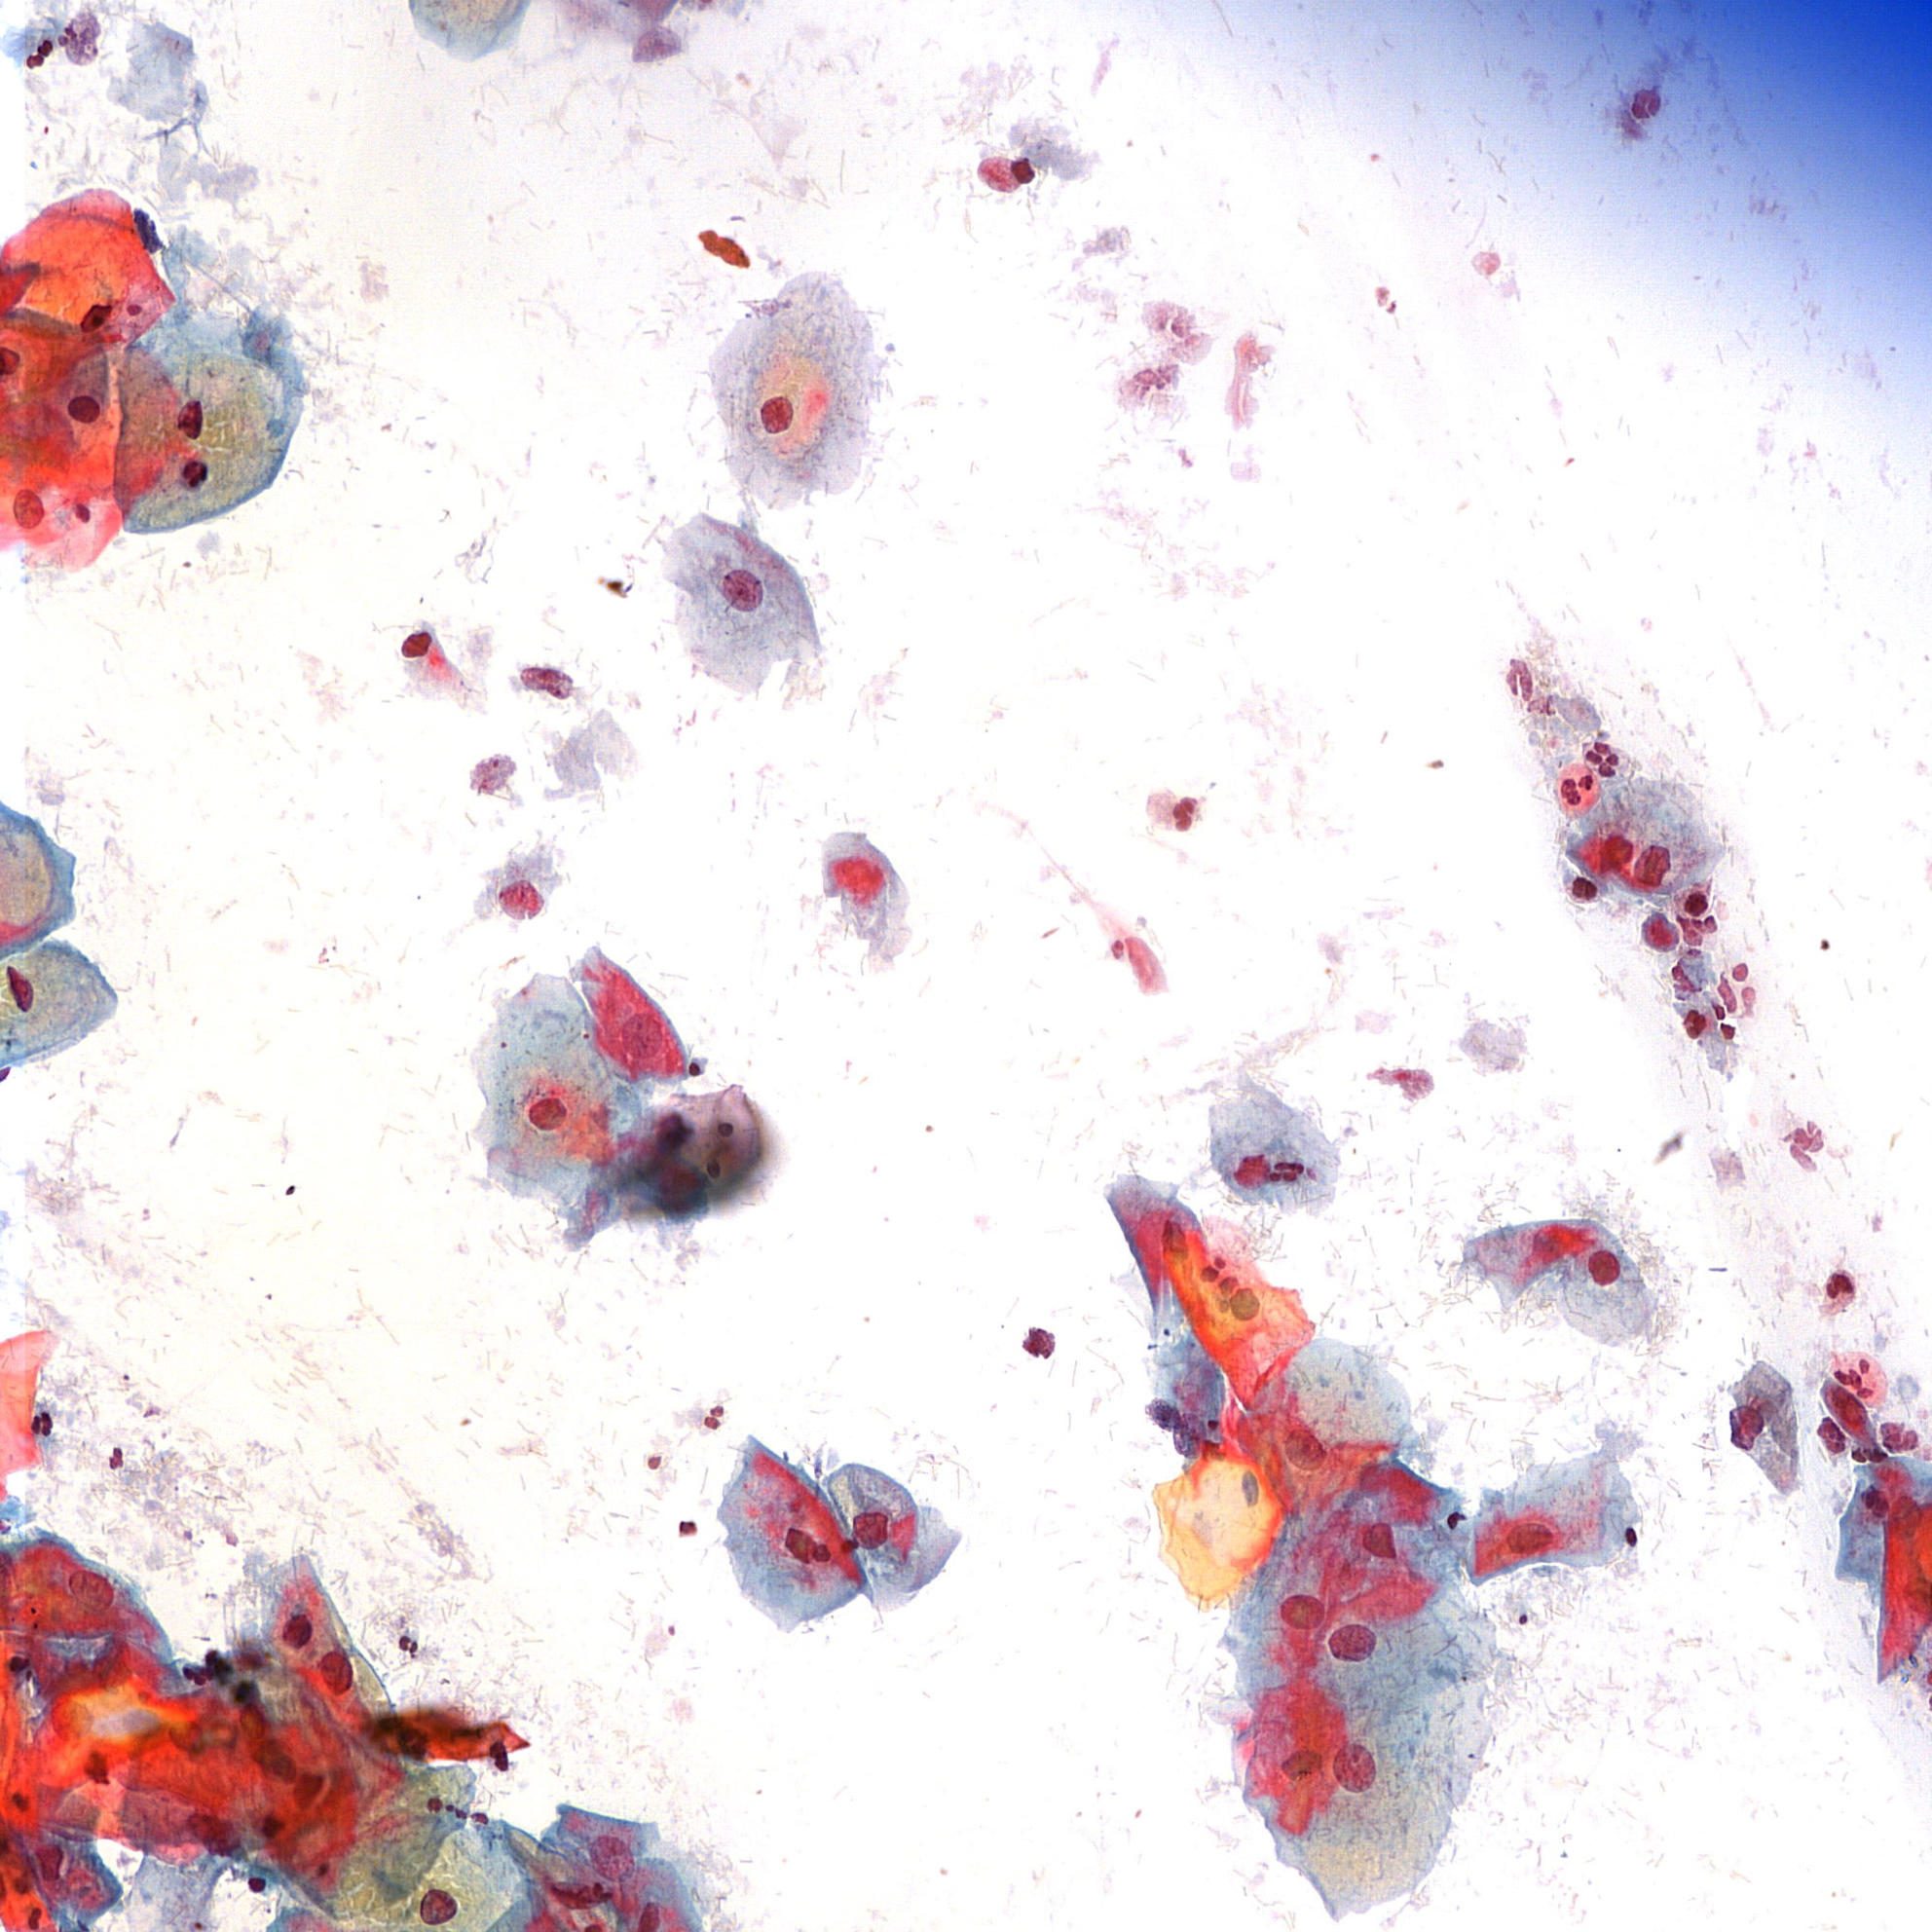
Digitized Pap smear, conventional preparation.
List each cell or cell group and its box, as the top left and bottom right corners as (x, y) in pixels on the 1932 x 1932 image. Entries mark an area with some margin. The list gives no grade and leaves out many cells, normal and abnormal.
- (632, 1361), (1043, 1714): epithelial cell abnormality